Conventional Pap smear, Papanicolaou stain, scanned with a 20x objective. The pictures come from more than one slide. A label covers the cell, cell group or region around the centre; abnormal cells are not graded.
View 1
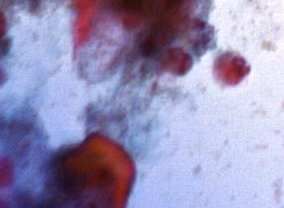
Screening result: not interpretable
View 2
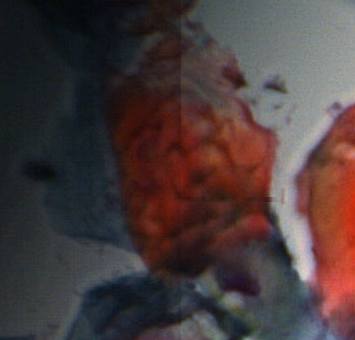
Screening result: not interpretable
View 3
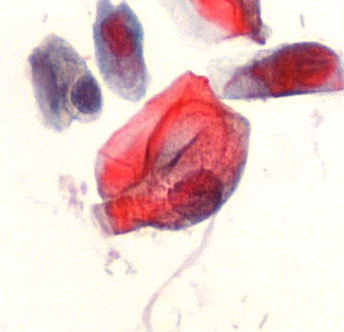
Screening result: abnormal epithelial cells
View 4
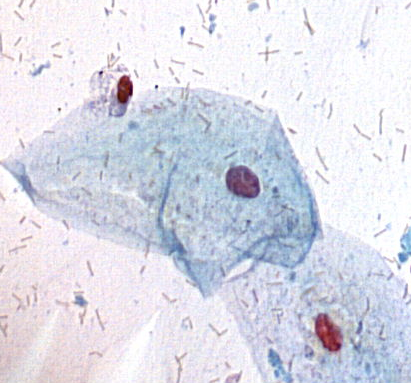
Screening result: normal cells (NILM)
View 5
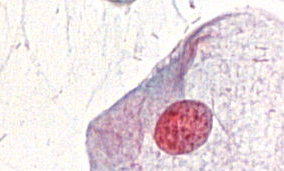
Screening result: abnormal epithelial cells